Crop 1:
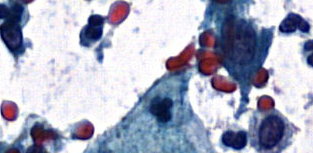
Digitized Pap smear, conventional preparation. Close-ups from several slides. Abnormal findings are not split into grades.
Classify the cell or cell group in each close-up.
Read as not suitable for evaluation.
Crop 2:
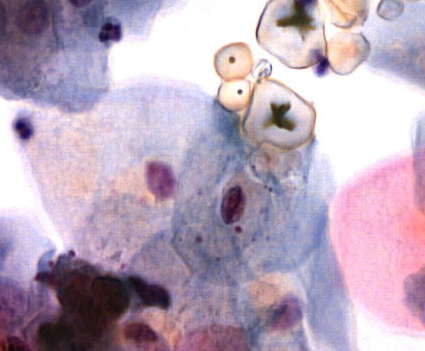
Interpretation: normal cells (NILM).
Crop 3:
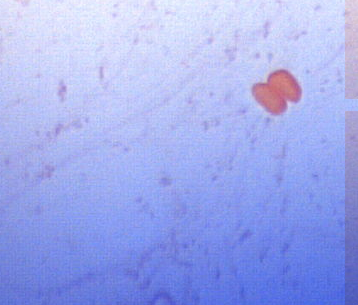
Not suitable for evaluation.